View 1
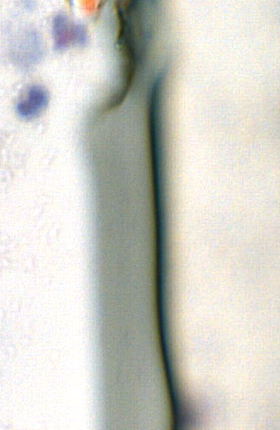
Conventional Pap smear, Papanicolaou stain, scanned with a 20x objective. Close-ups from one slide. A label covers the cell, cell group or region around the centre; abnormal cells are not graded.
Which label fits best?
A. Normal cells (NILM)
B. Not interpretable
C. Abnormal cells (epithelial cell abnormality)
B. Not interpretable
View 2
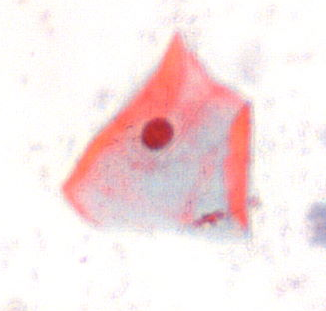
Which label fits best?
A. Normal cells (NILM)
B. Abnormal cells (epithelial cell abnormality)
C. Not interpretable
A. Normal cells (NILM)
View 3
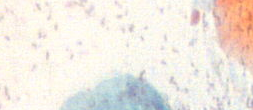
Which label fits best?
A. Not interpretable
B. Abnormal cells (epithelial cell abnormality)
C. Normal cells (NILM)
A. Not interpretable